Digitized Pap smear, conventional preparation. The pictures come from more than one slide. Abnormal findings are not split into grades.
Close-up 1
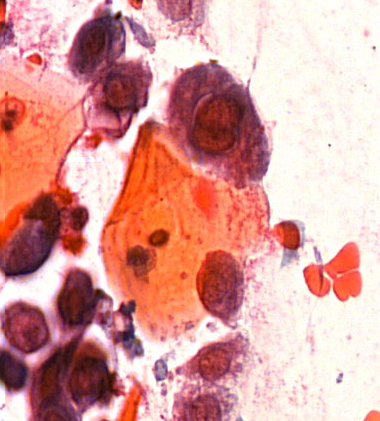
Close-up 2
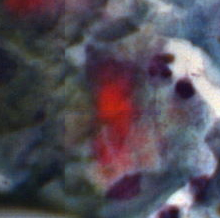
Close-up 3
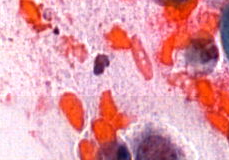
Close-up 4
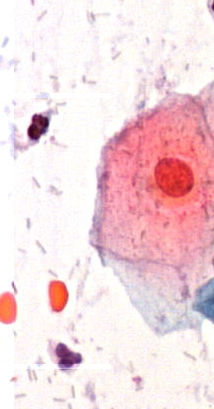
Close-up 1: abnormal epithelial cells
Close-up 2: unsuitable for assessment
Close-up 3: unsuitable for assessment
Close-up 4: normal cells (NILM)